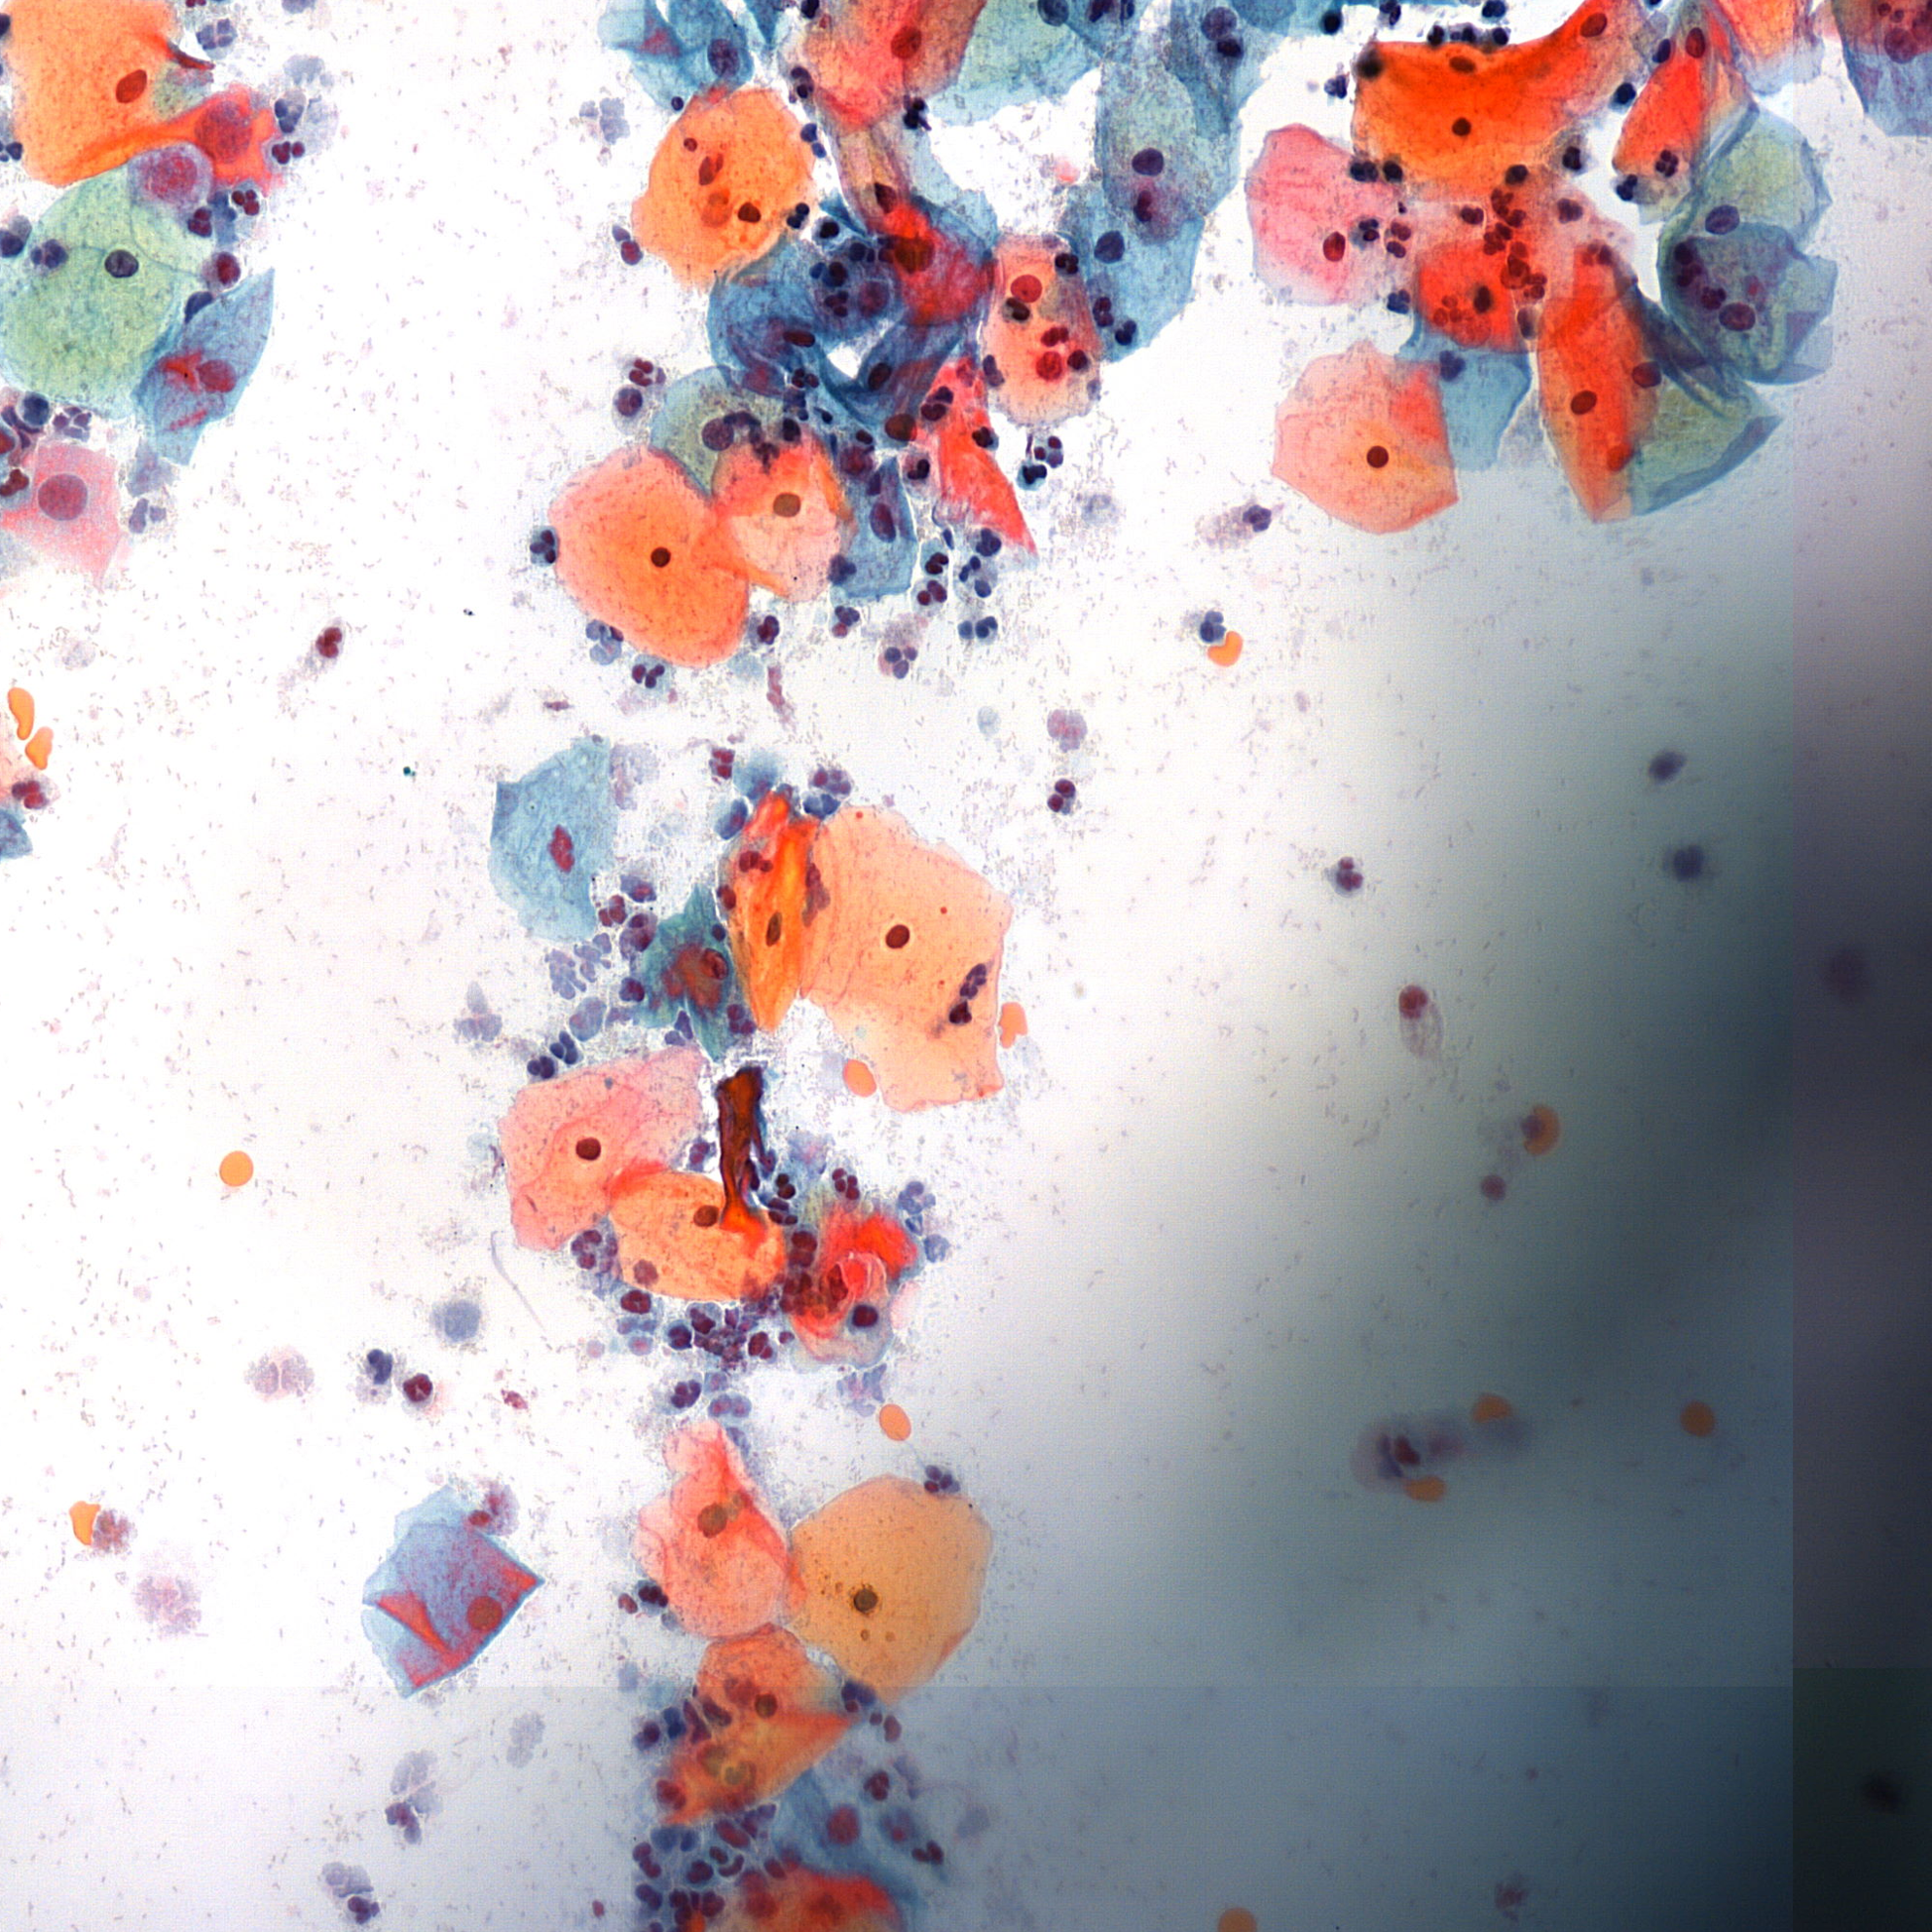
Conventional Pap smear, Papanicolaou stain, scanned with a 20x objective.
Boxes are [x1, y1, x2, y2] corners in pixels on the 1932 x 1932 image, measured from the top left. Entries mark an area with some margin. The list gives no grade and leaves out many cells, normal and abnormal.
Normal cells (NILM): [15, 156, 227, 387]; [278, 1399, 618, 1775]